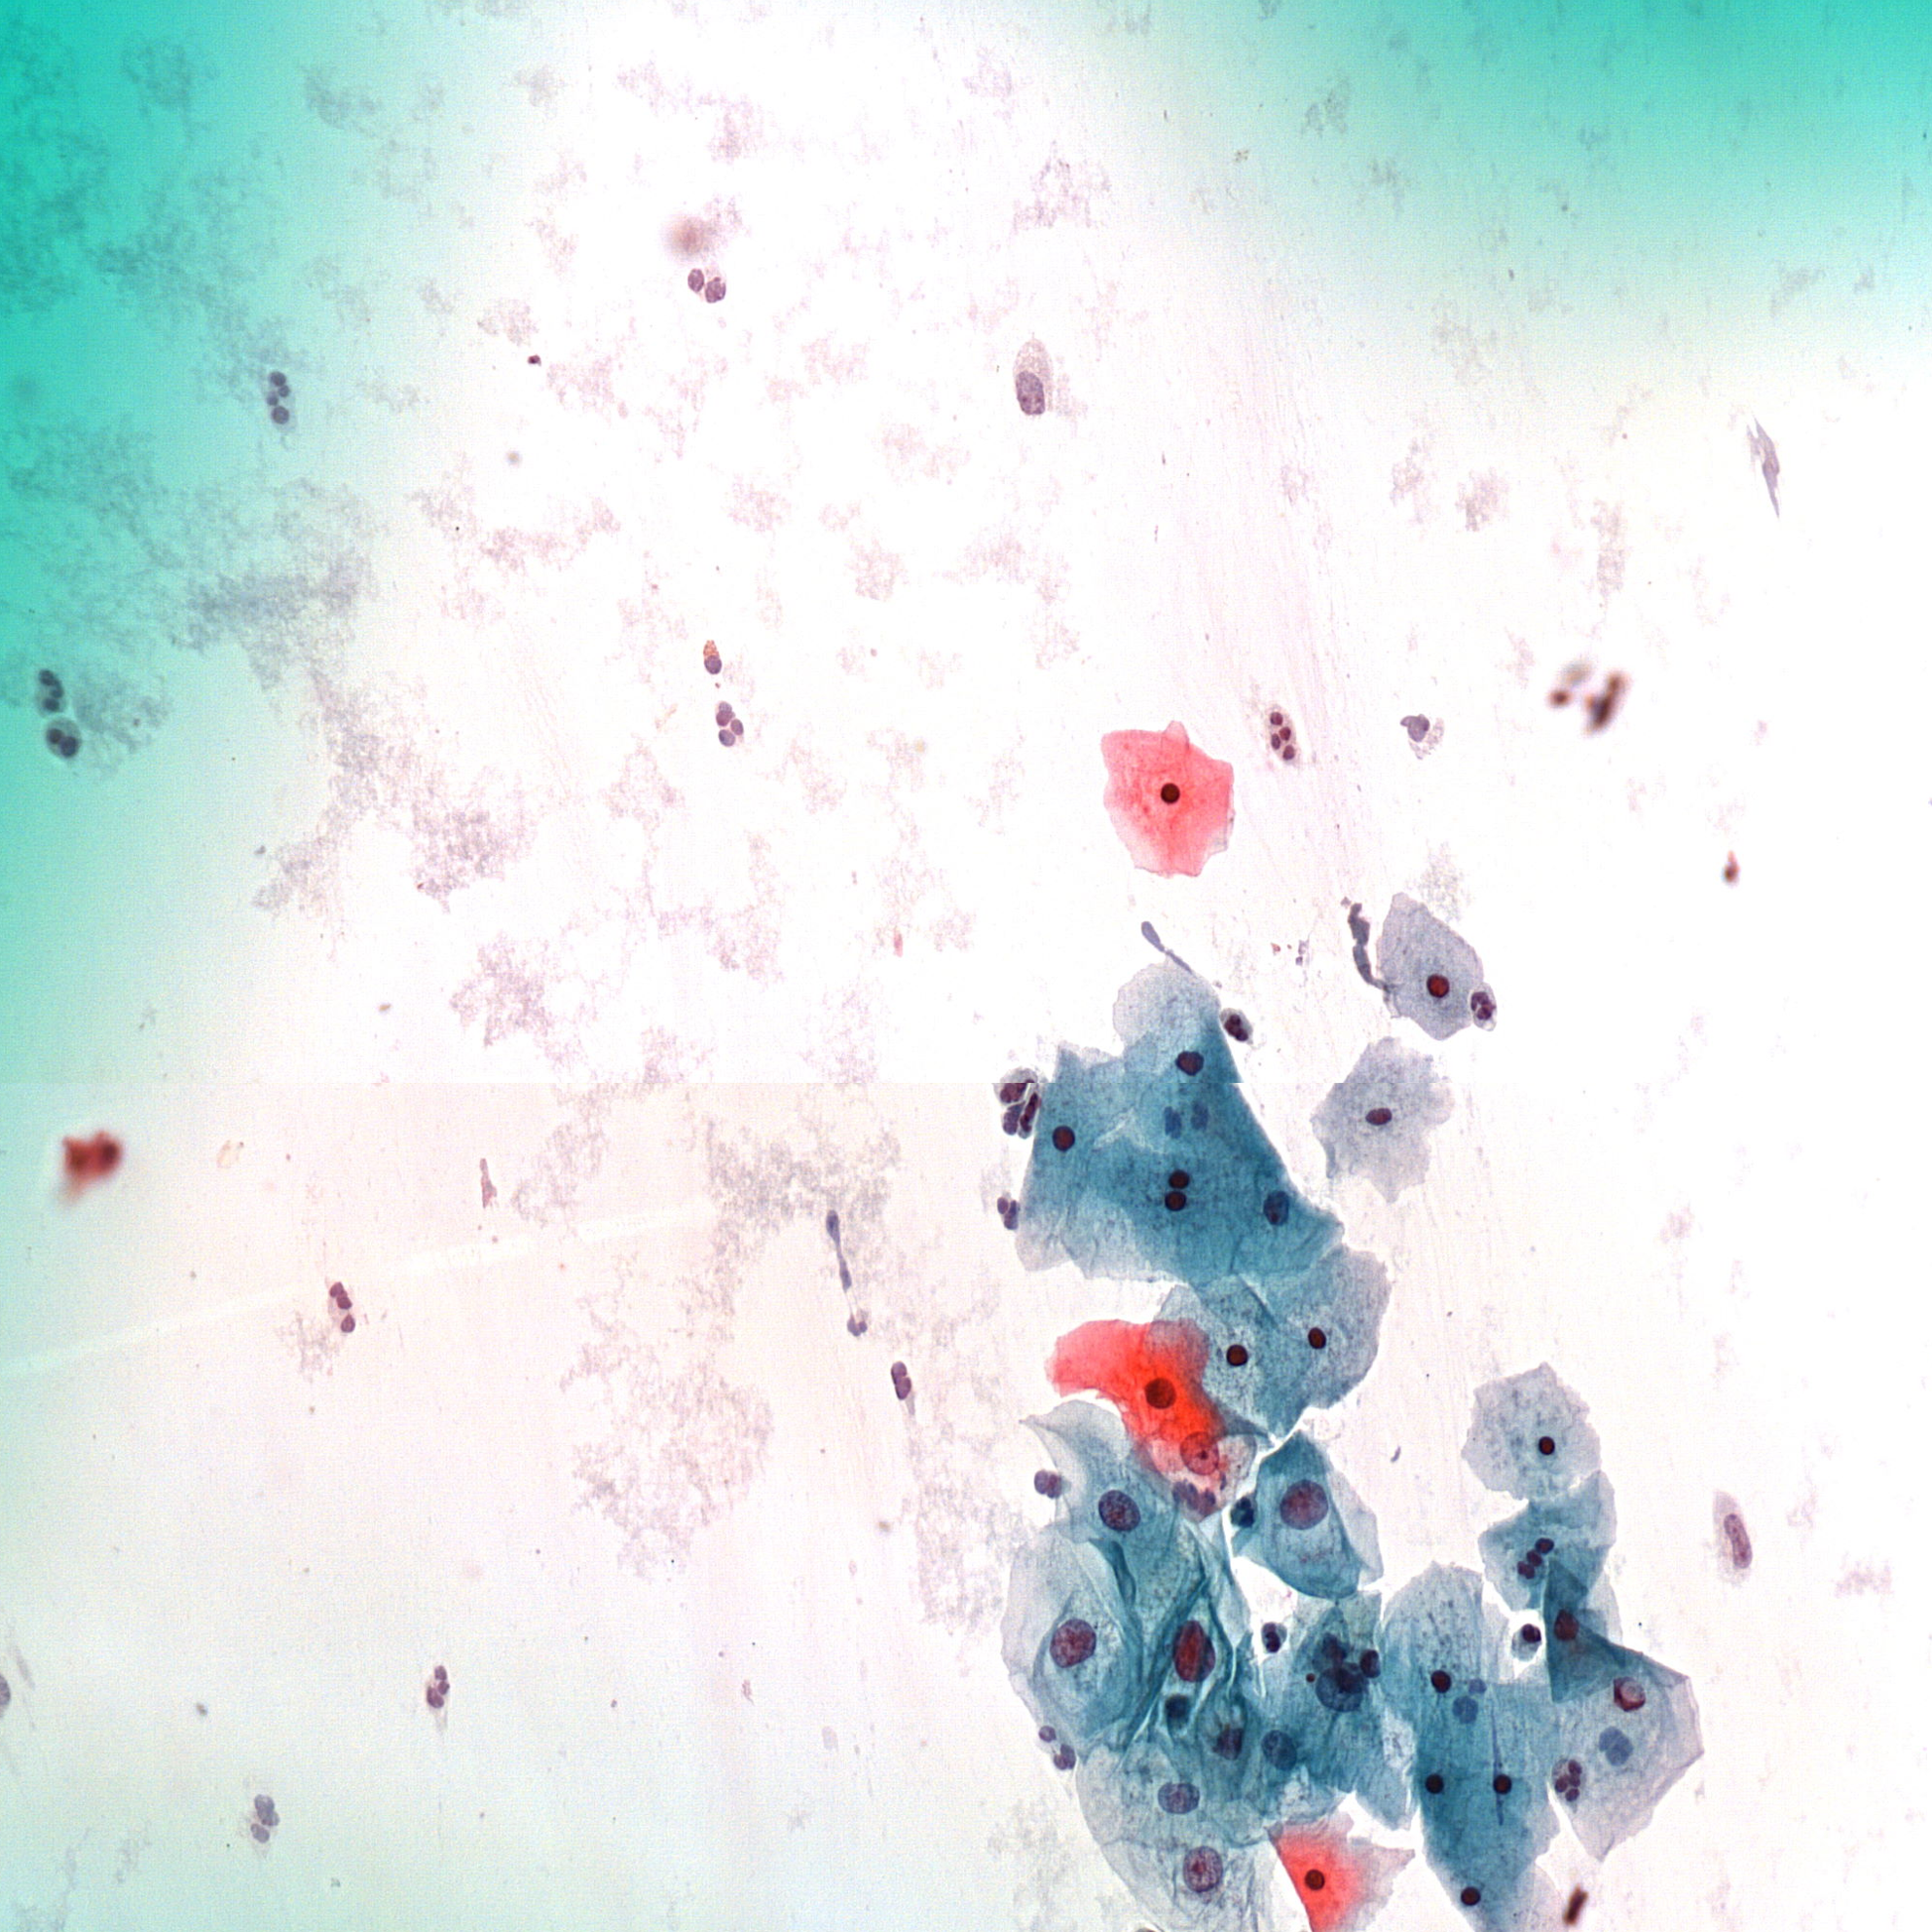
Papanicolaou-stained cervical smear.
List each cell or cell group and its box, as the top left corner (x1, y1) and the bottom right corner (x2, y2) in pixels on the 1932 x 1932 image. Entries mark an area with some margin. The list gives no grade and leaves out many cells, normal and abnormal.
Epithelial cell abnormality: x1=951, y1=1377, x2=1344, y2=1856; x1=1045, y1=1733, x2=1281, y2=1932
Normal cells (NILM): x1=1007, y1=626, x2=1324, y2=961